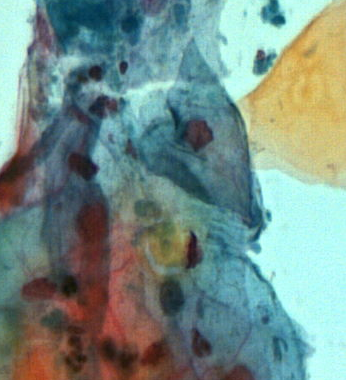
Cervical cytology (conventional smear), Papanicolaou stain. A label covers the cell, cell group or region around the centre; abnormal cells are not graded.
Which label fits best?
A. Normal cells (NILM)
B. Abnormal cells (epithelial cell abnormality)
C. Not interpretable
A. Normal cells (NILM)